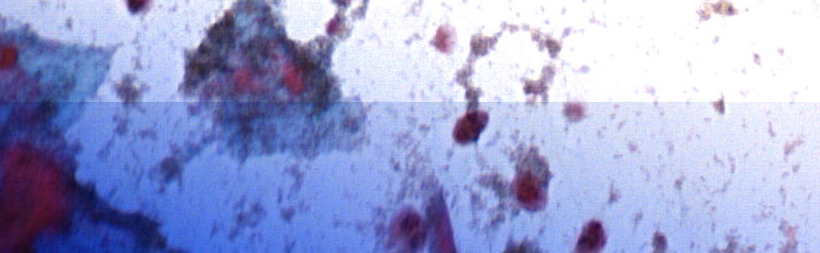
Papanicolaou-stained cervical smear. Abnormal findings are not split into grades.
Interpretation: unsuitable for assessment.